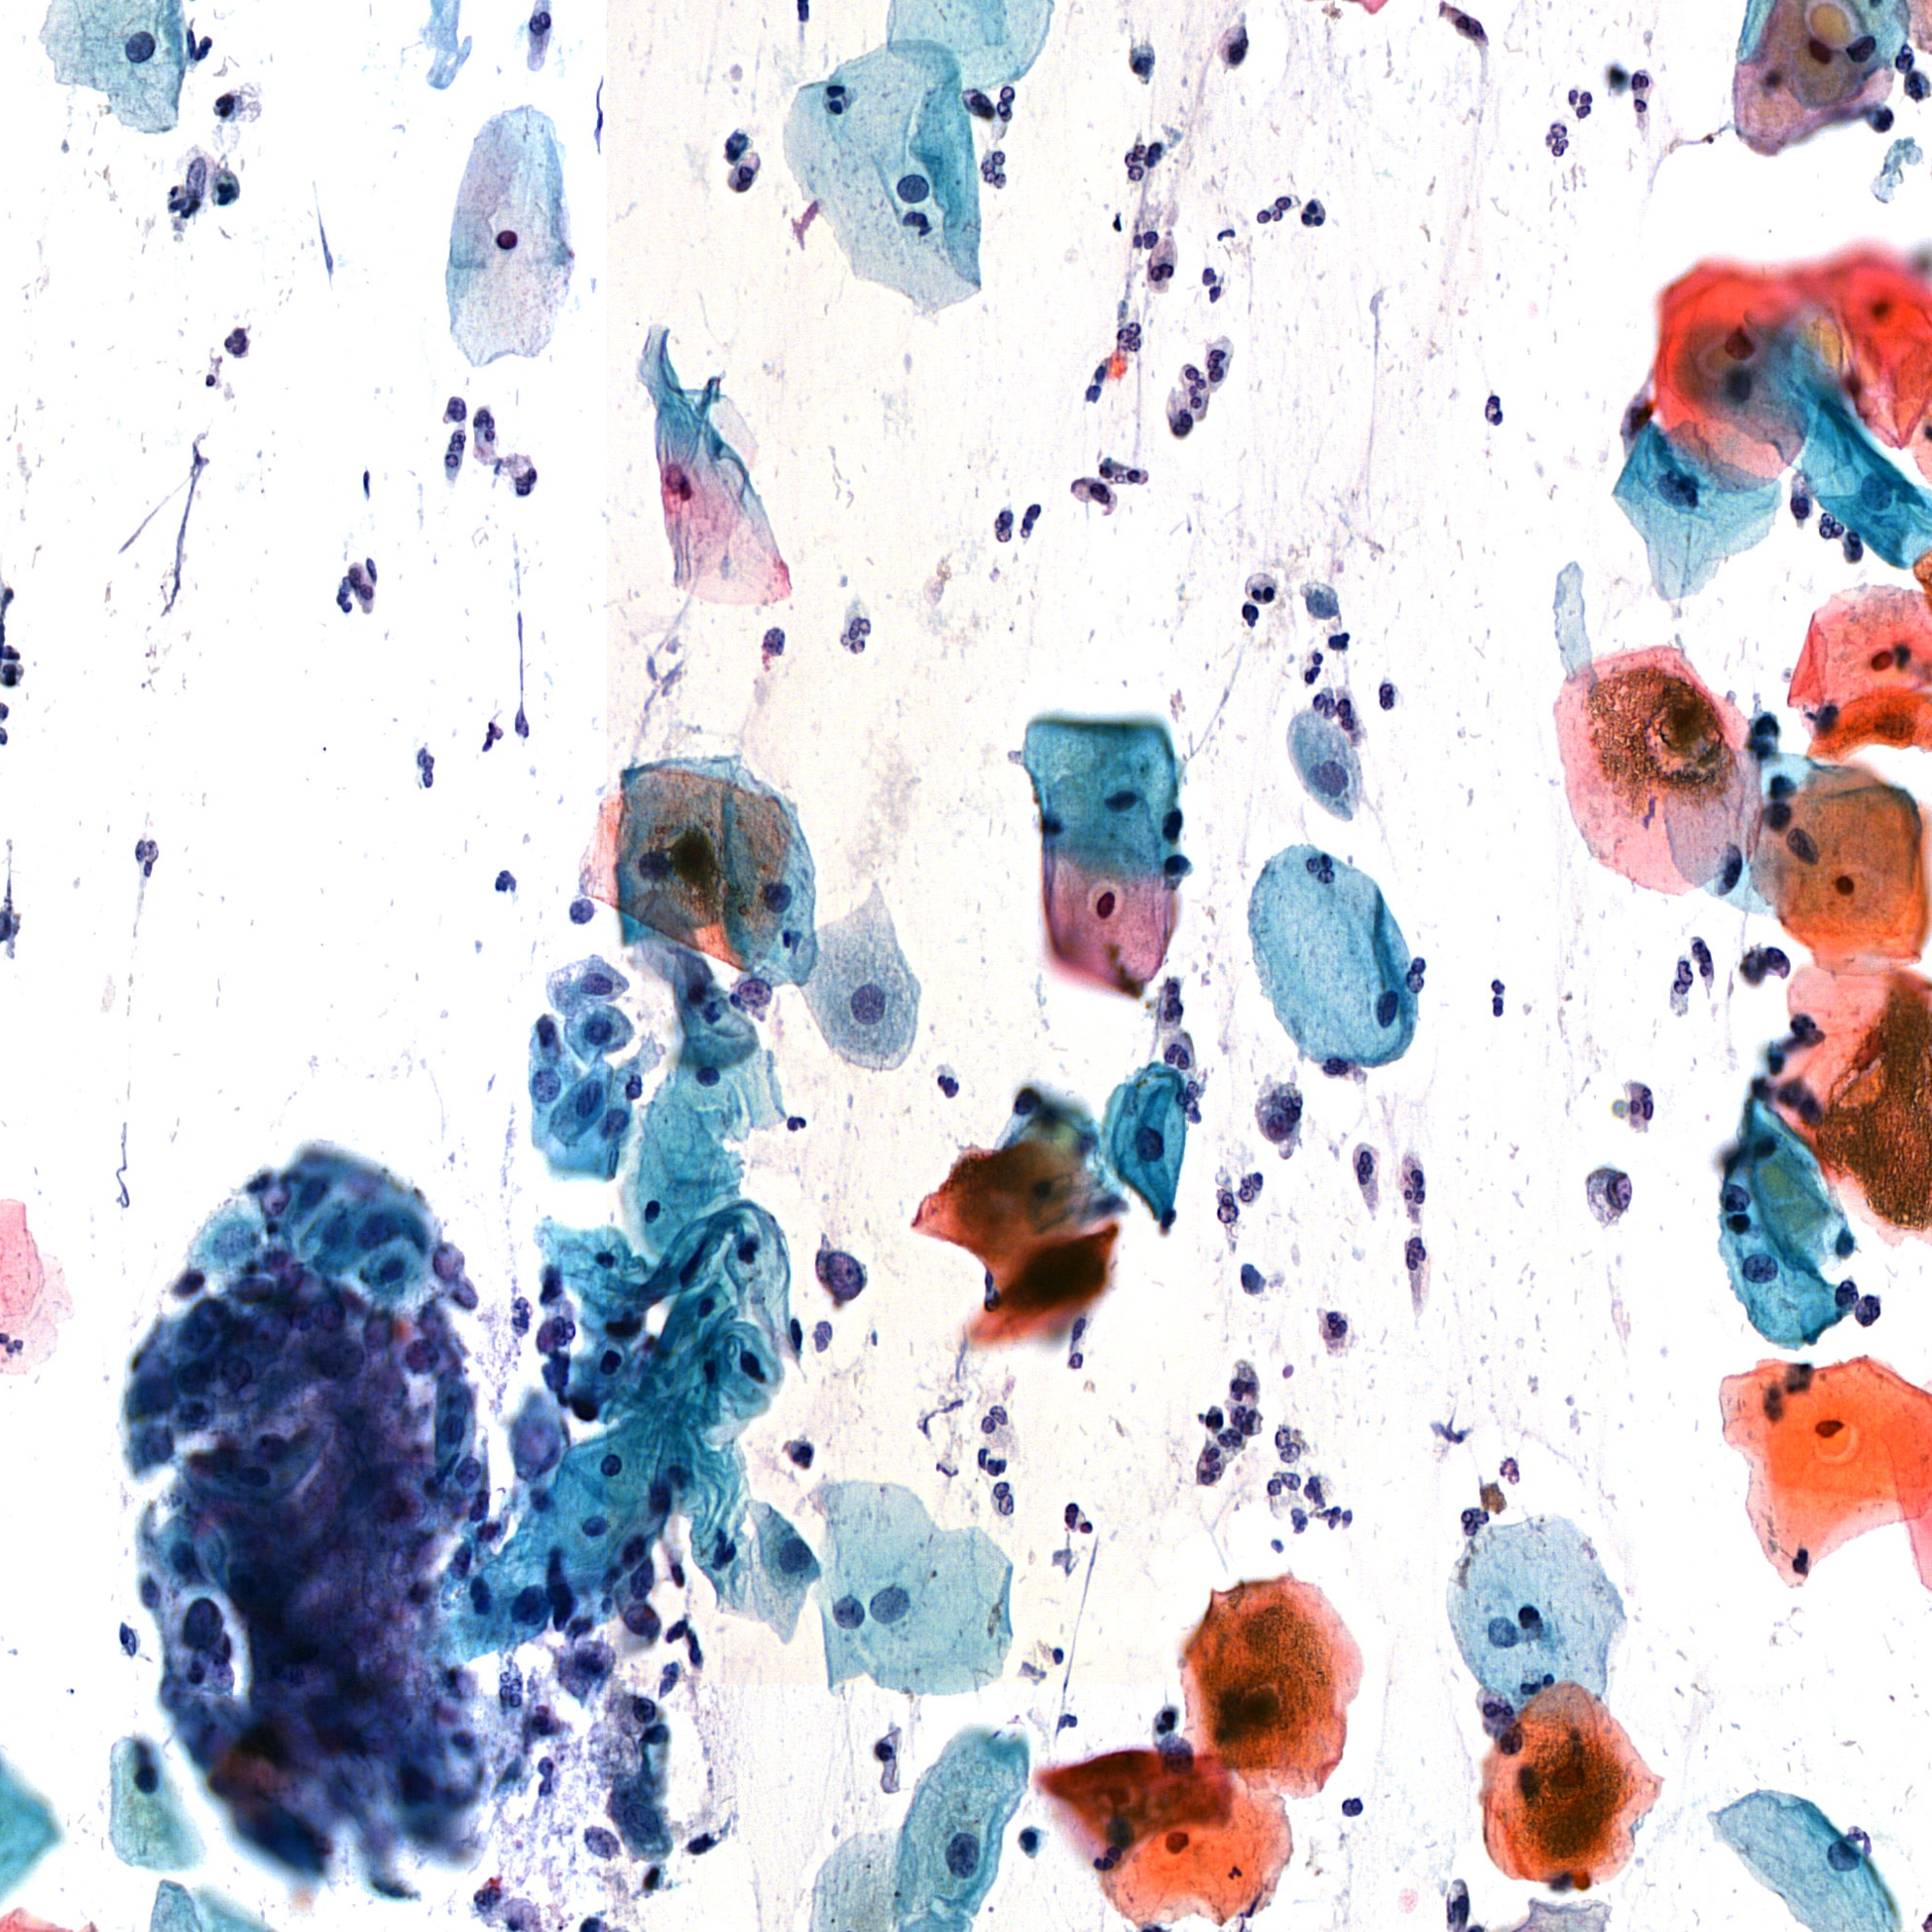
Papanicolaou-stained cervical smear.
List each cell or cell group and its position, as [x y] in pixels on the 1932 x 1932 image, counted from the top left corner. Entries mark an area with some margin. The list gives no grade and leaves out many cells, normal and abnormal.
1. Normal cells (NILM): [122 62]
2. Normal cells (NILM): [1804 77]
3. Normal cells (NILM): [918 198]
4. Normal cells (NILM): [513 234]
5. Normal cells (NILM): [720 489]
6. Normal cells (NILM): [1103 853]
7. Normal cells (NILM): [1334 959]
8. Abnormal epithelial cells: [332 1223]
9. Normal cells (NILM): [891 1588]
10. Normal cells (NILM): [1536 1658]
11. Abnormal epithelial cells: [926 1802]
12. Normal cells (NILM): [143 1820]
13. Normal cells (NILM): [1789 1866]